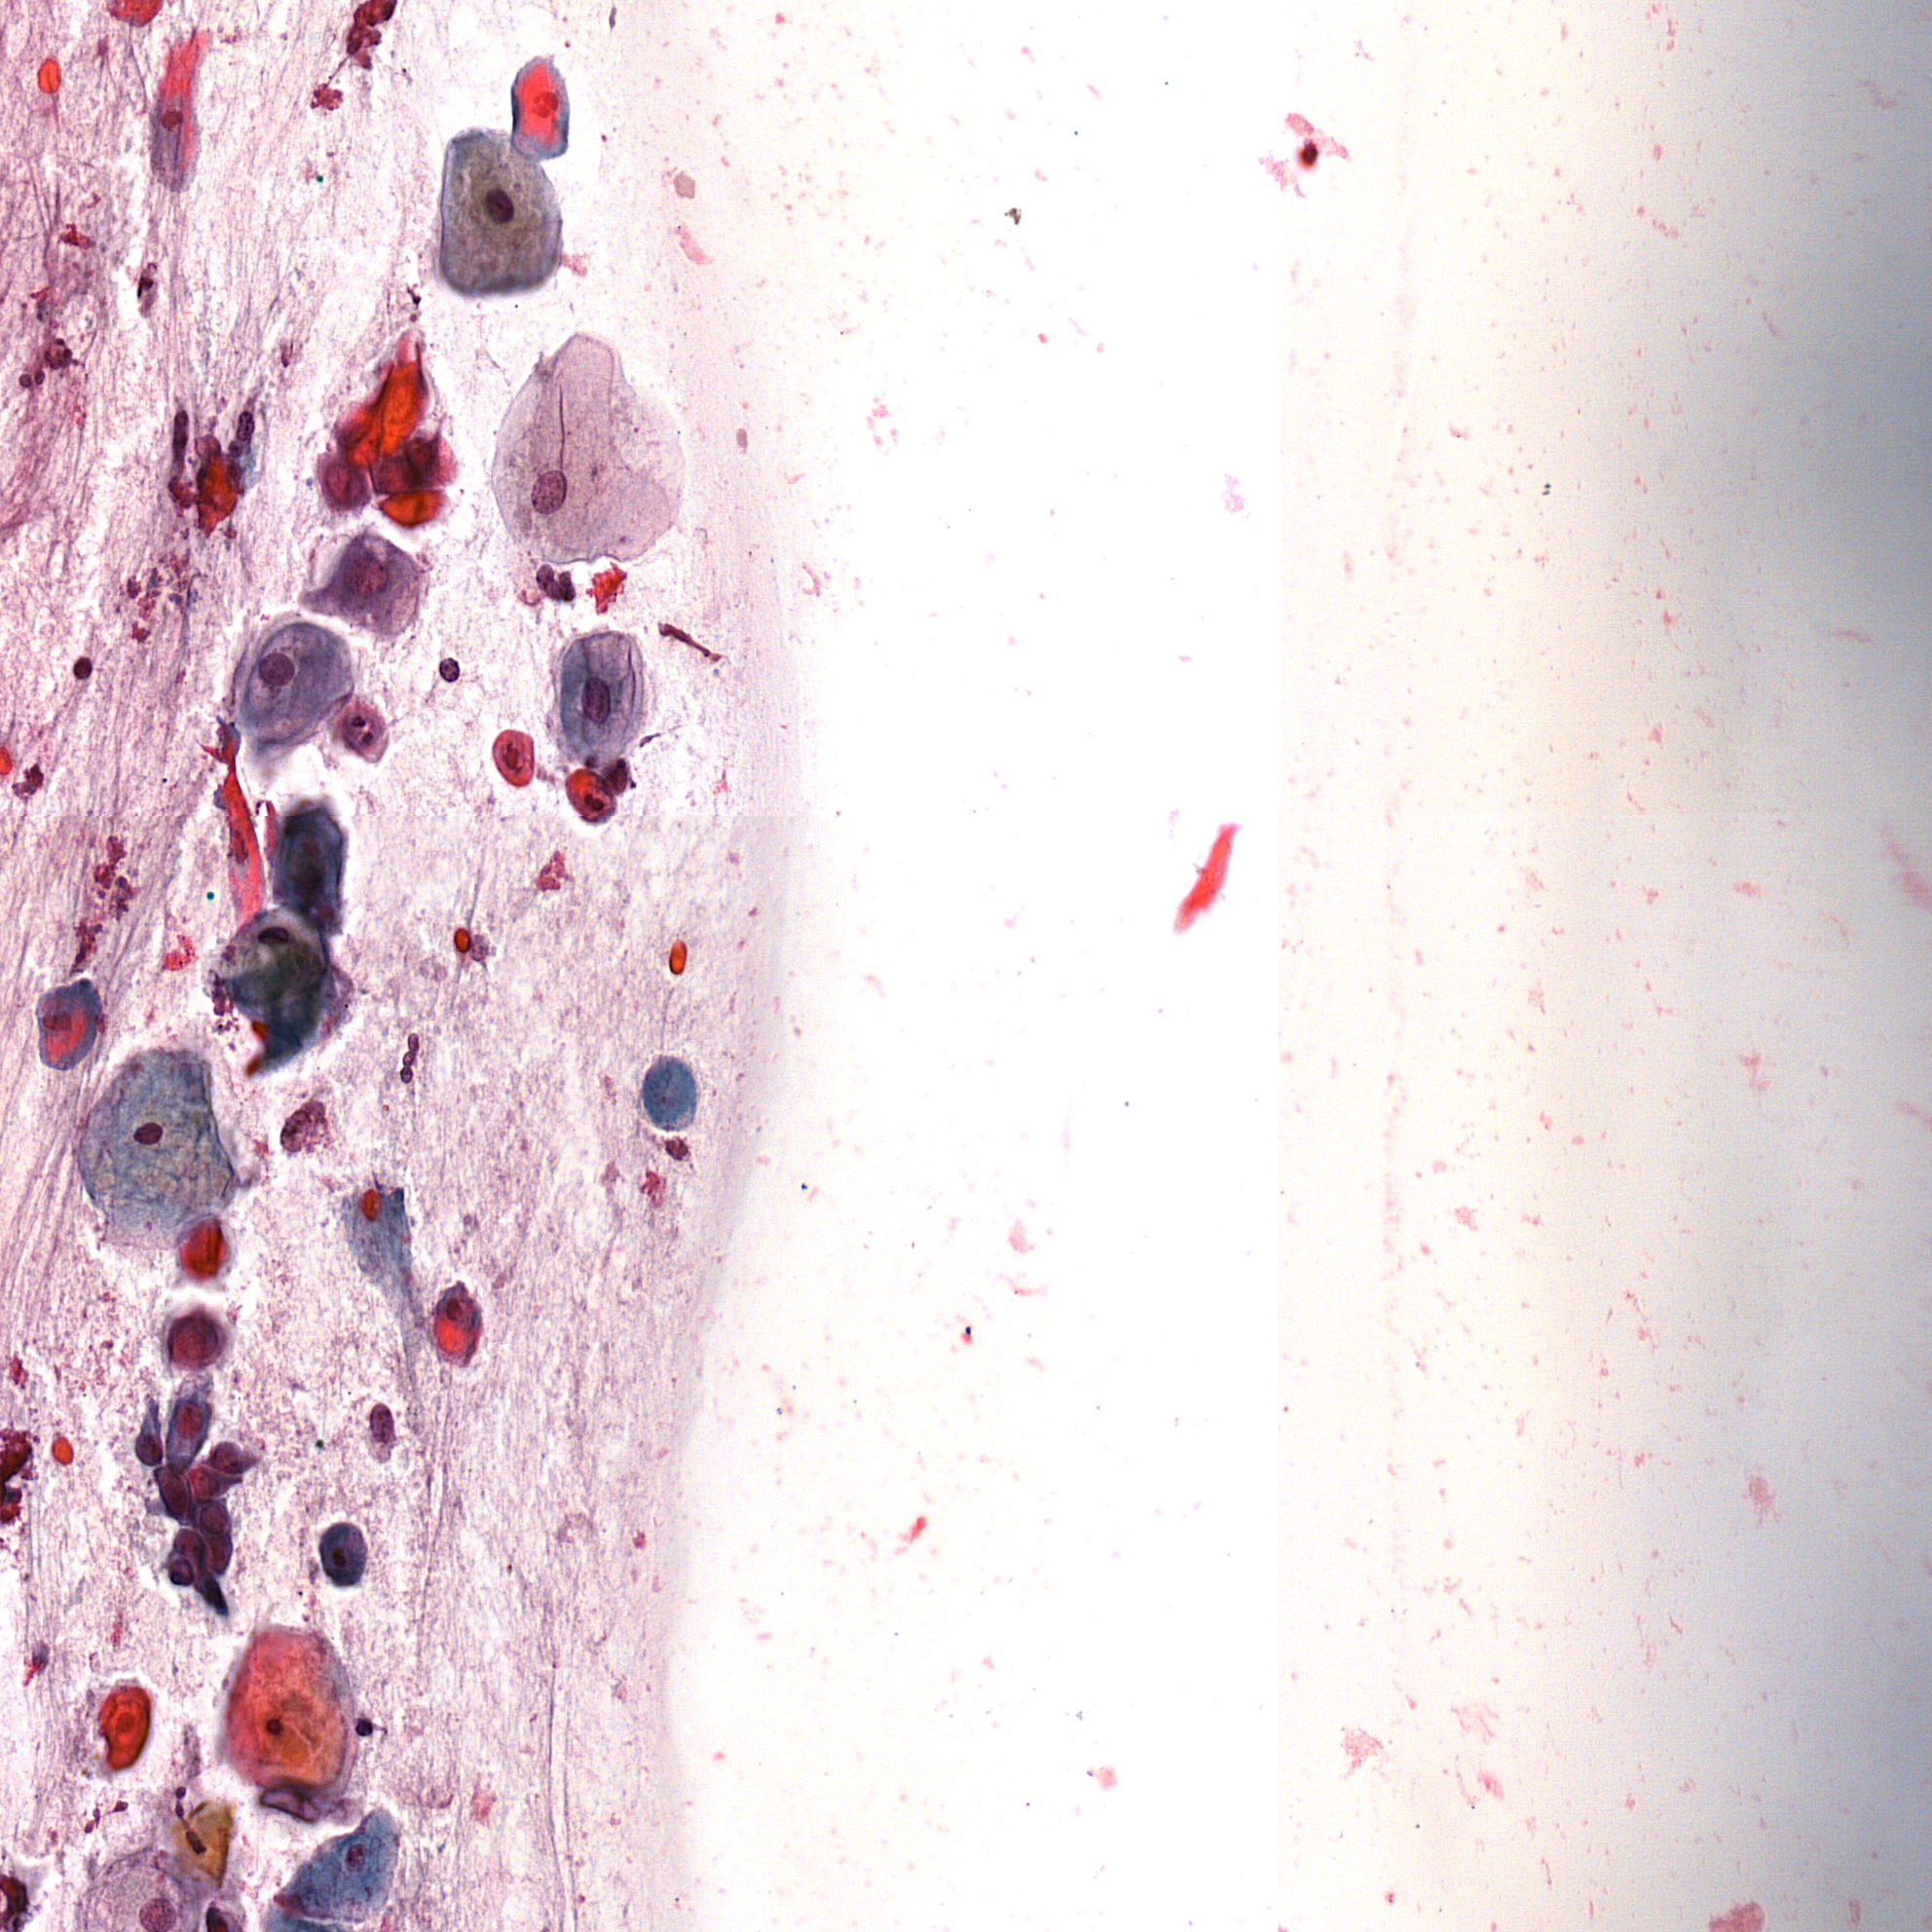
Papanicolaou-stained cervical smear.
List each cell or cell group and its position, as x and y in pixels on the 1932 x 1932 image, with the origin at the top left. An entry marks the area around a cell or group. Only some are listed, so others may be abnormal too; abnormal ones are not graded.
Negative for intraepithelial lesion or malignancy (NILM): x=490, y=212; x=586, y=471; x=159, y=1153